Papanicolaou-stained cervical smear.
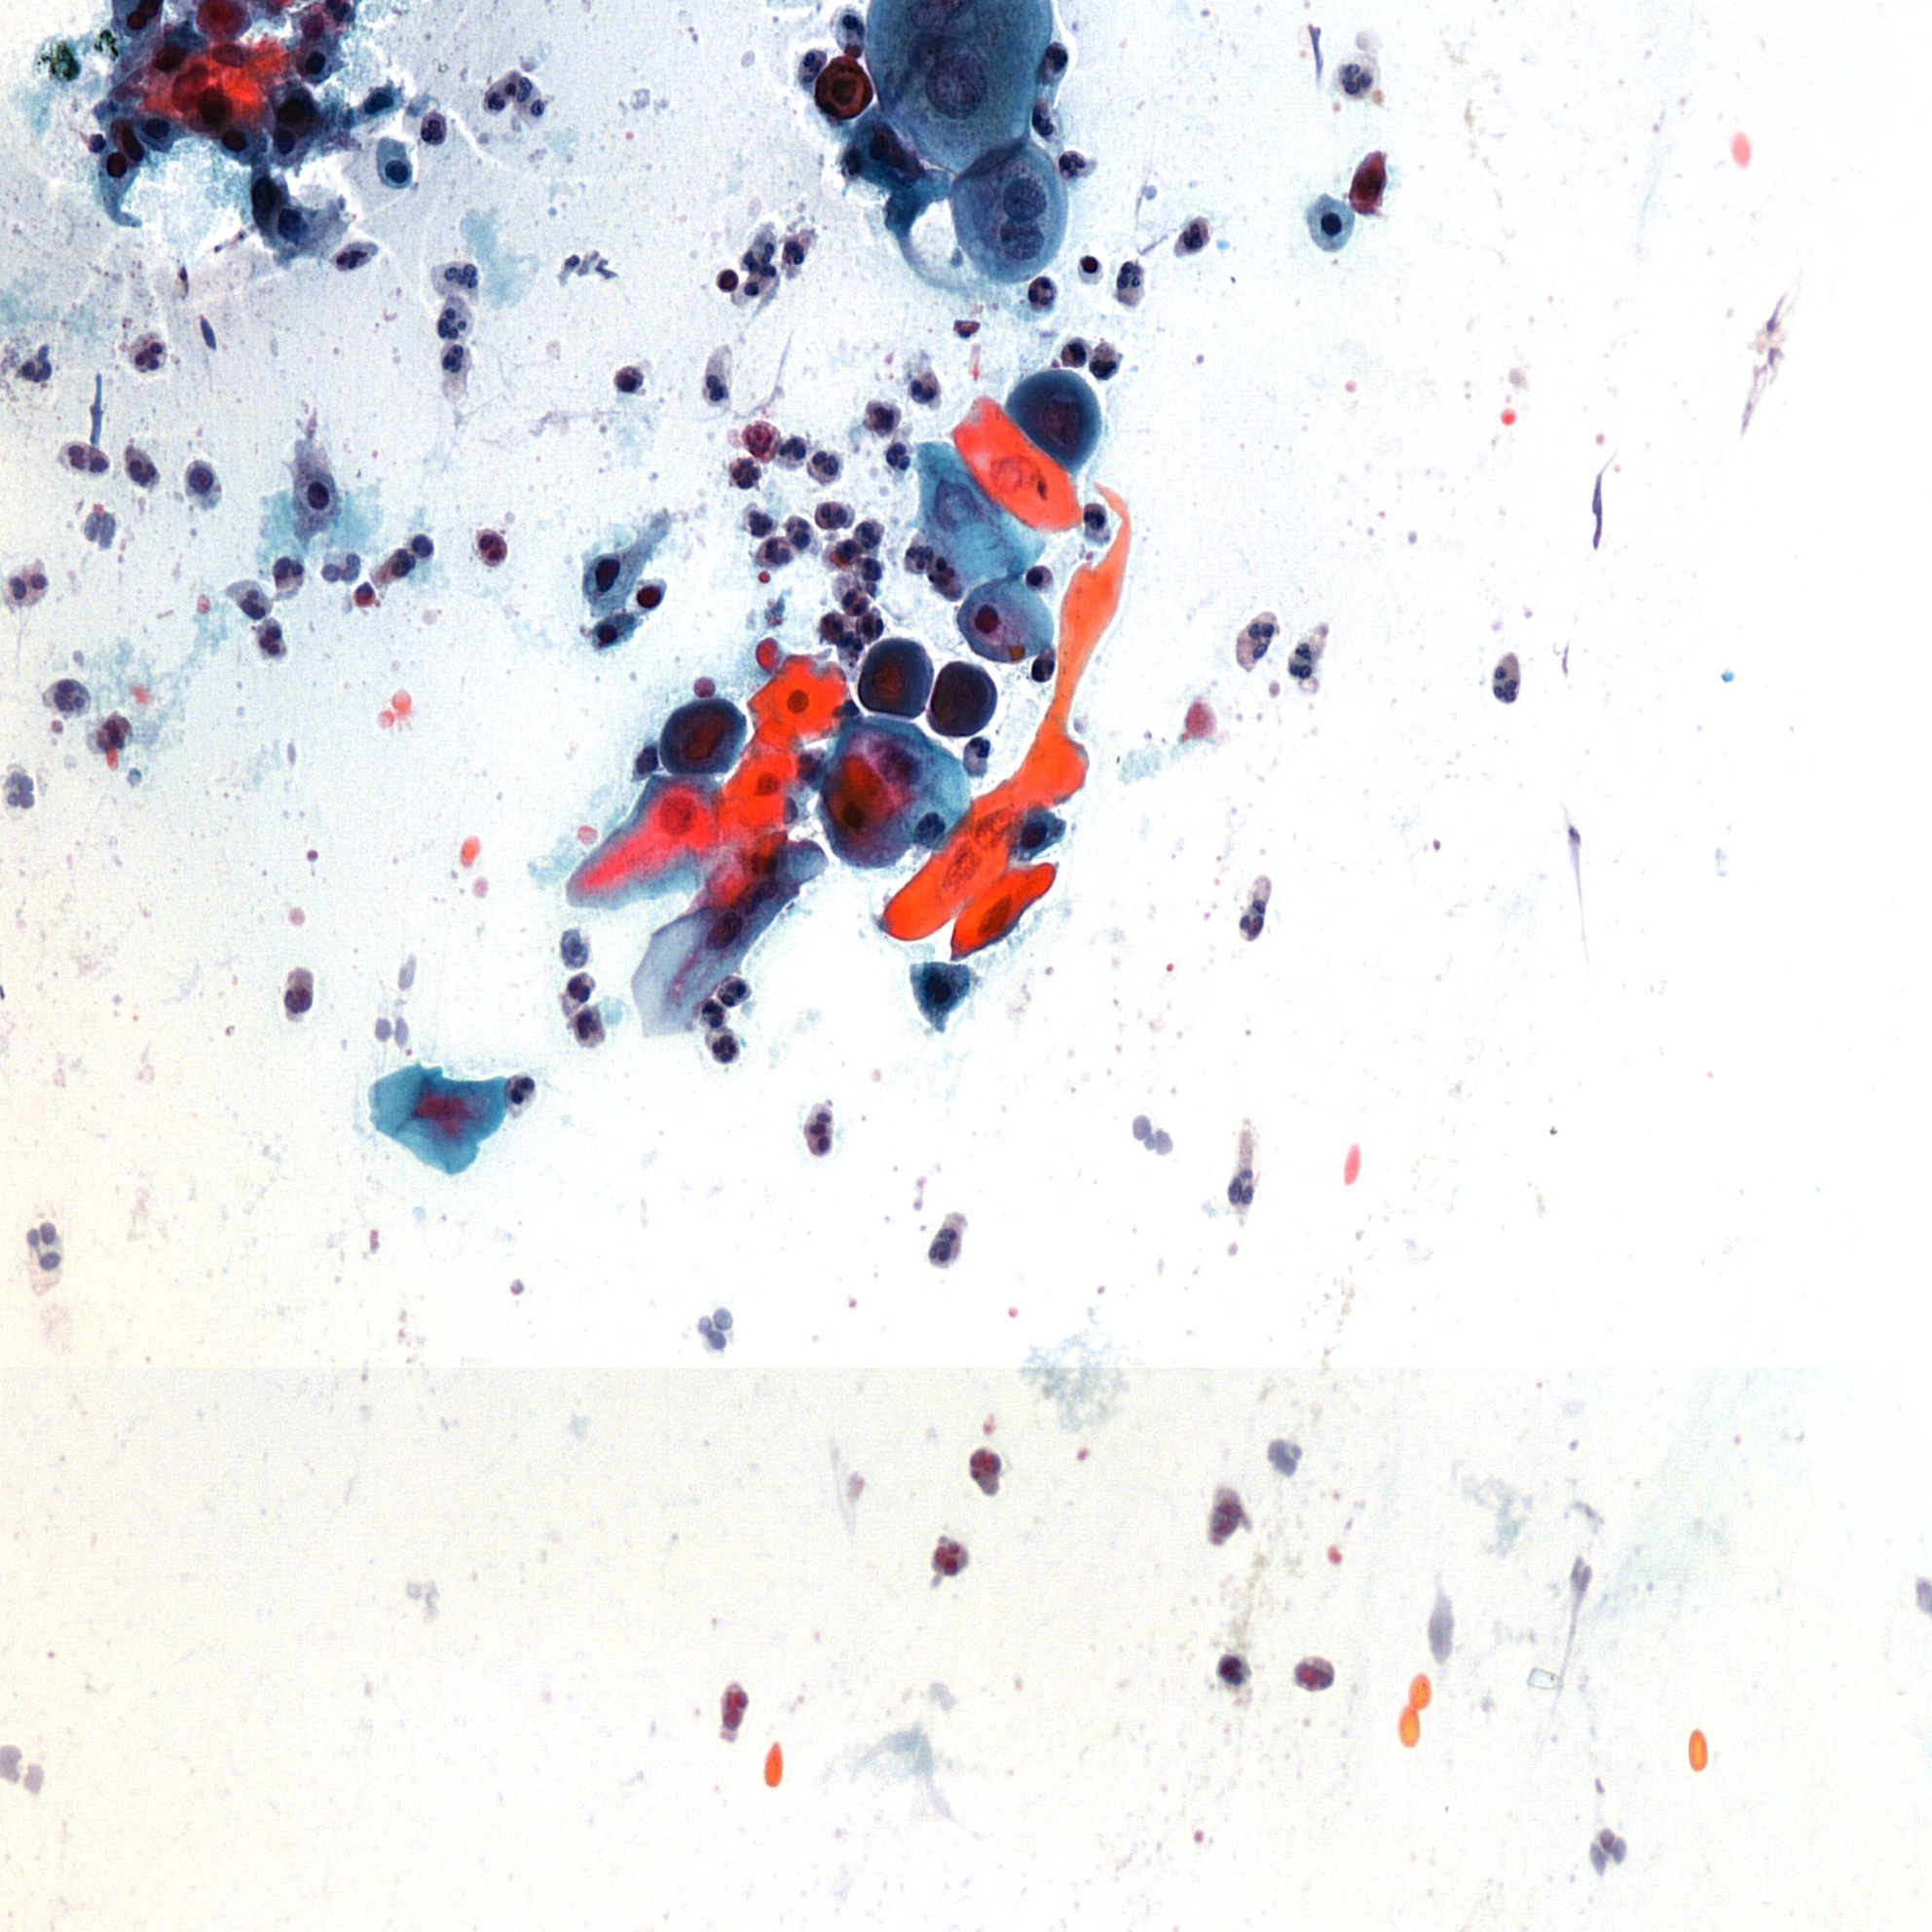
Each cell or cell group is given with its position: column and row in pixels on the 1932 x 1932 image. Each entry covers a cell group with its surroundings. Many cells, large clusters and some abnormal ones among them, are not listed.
- column 222, row 79: epithelial cell abnormality
- column 963, row 186: not interpretable
- column 316, row 521: not interpretable
- column 975, row 544: epithelial cell abnormality
- column 970, row 874: epithelial cell abnormality
- column 446, row 1120: normal, NILM